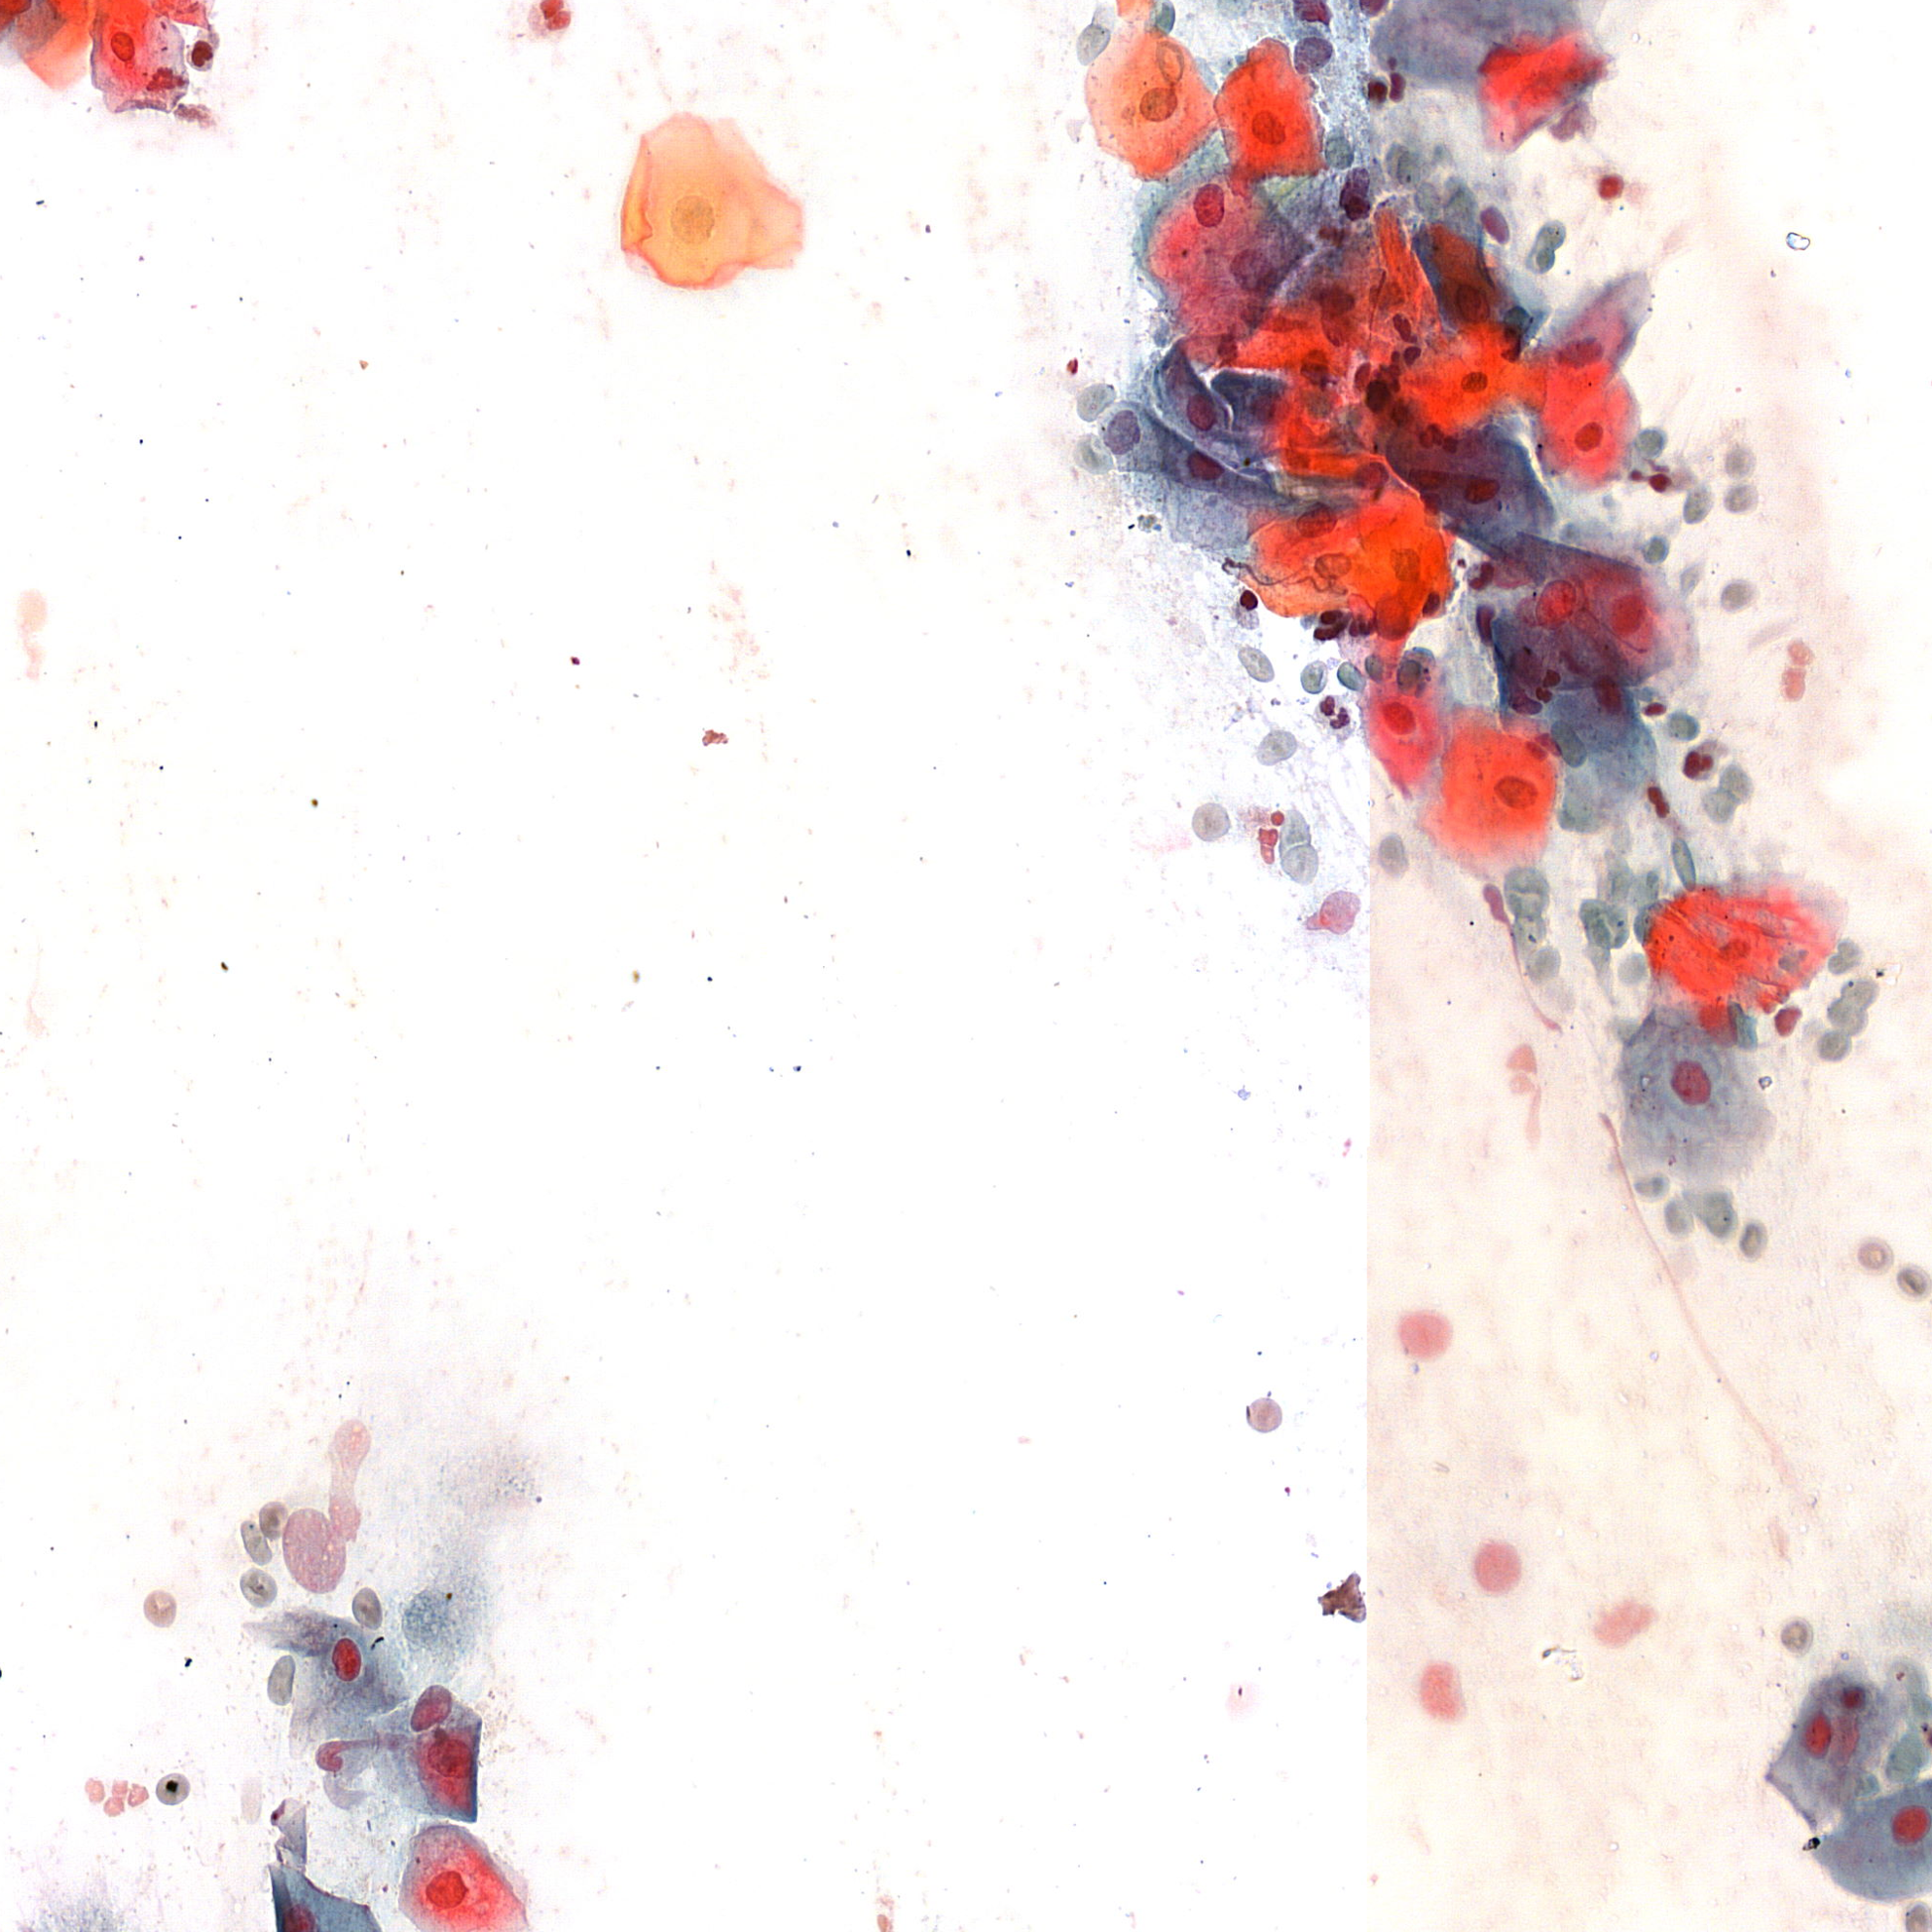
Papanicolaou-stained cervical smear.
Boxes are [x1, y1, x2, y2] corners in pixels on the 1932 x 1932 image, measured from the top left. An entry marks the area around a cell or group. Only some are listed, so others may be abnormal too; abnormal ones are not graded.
Normal cells (NILM): [0, 0, 304, 201]; [524, 14, 888, 389]; [312, 1745, 611, 1932]